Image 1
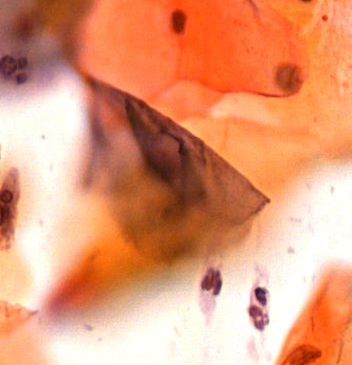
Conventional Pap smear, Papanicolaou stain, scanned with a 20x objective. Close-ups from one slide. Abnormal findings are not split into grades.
Seen here: normal, NILM.
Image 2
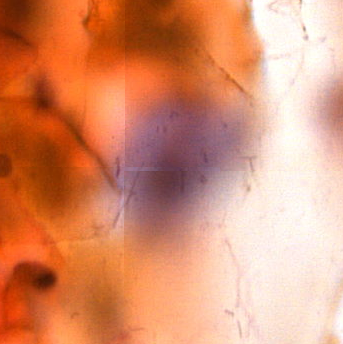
Seen here: unsuitable for assessment.
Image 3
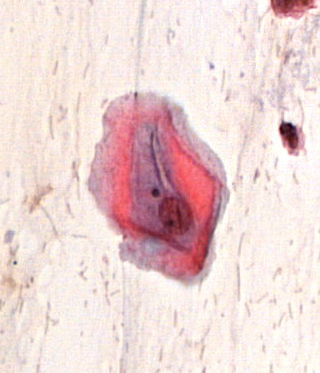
Normal, NILM.
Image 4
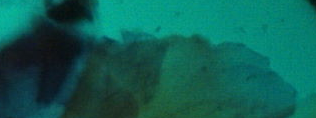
Seen here: abnormal epithelial cells.